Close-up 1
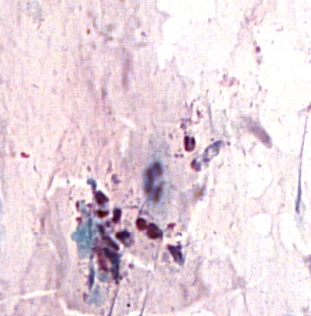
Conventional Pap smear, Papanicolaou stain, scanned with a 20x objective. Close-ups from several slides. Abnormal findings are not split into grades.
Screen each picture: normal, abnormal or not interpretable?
Not suitable for evaluation.
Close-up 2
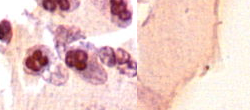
Read as abnormal epithelial cells.
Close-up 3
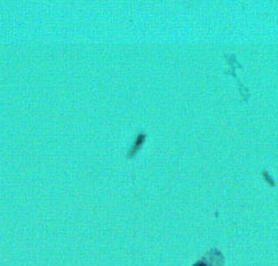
Seen here: not suitable for evaluation.